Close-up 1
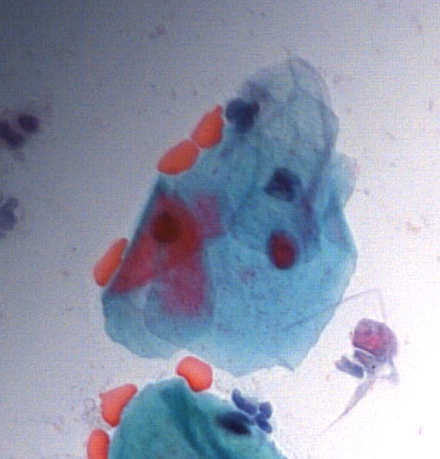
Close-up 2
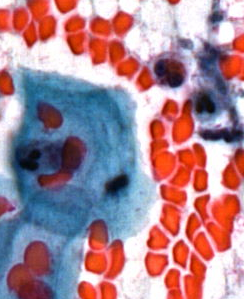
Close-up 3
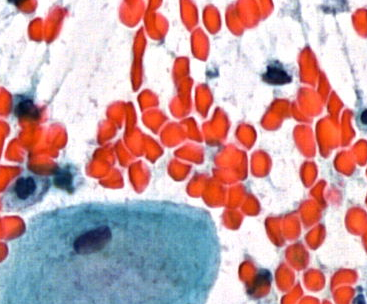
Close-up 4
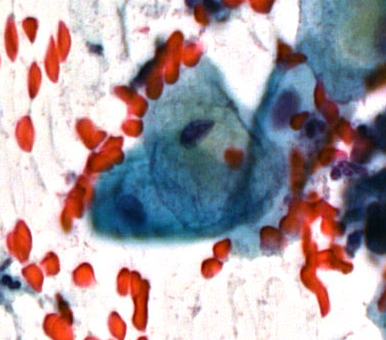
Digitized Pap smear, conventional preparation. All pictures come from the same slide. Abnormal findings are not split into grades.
Close-up 1: negative for intraepithelial lesion or malignancy (NILM)
Close-up 2: negative for intraepithelial lesion or malignancy (NILM)
Close-up 3: negative for intraepithelial lesion or malignancy (NILM)
Close-up 4: negative for intraepithelial lesion or malignancy (NILM)